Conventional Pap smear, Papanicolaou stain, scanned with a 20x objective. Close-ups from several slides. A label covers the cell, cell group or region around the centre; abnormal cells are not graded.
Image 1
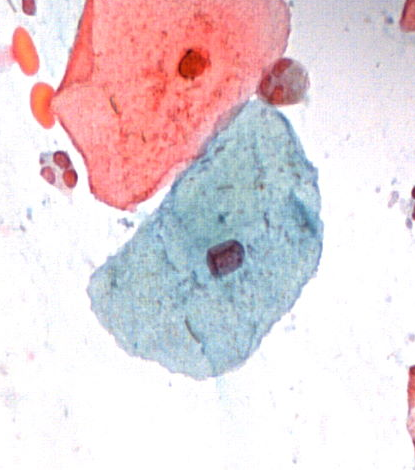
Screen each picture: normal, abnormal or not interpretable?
Interpretation: no epithelial abnormality (NILM).
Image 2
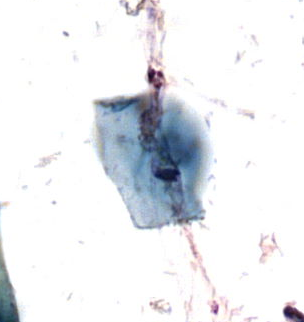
Interpretation: not interpretable.